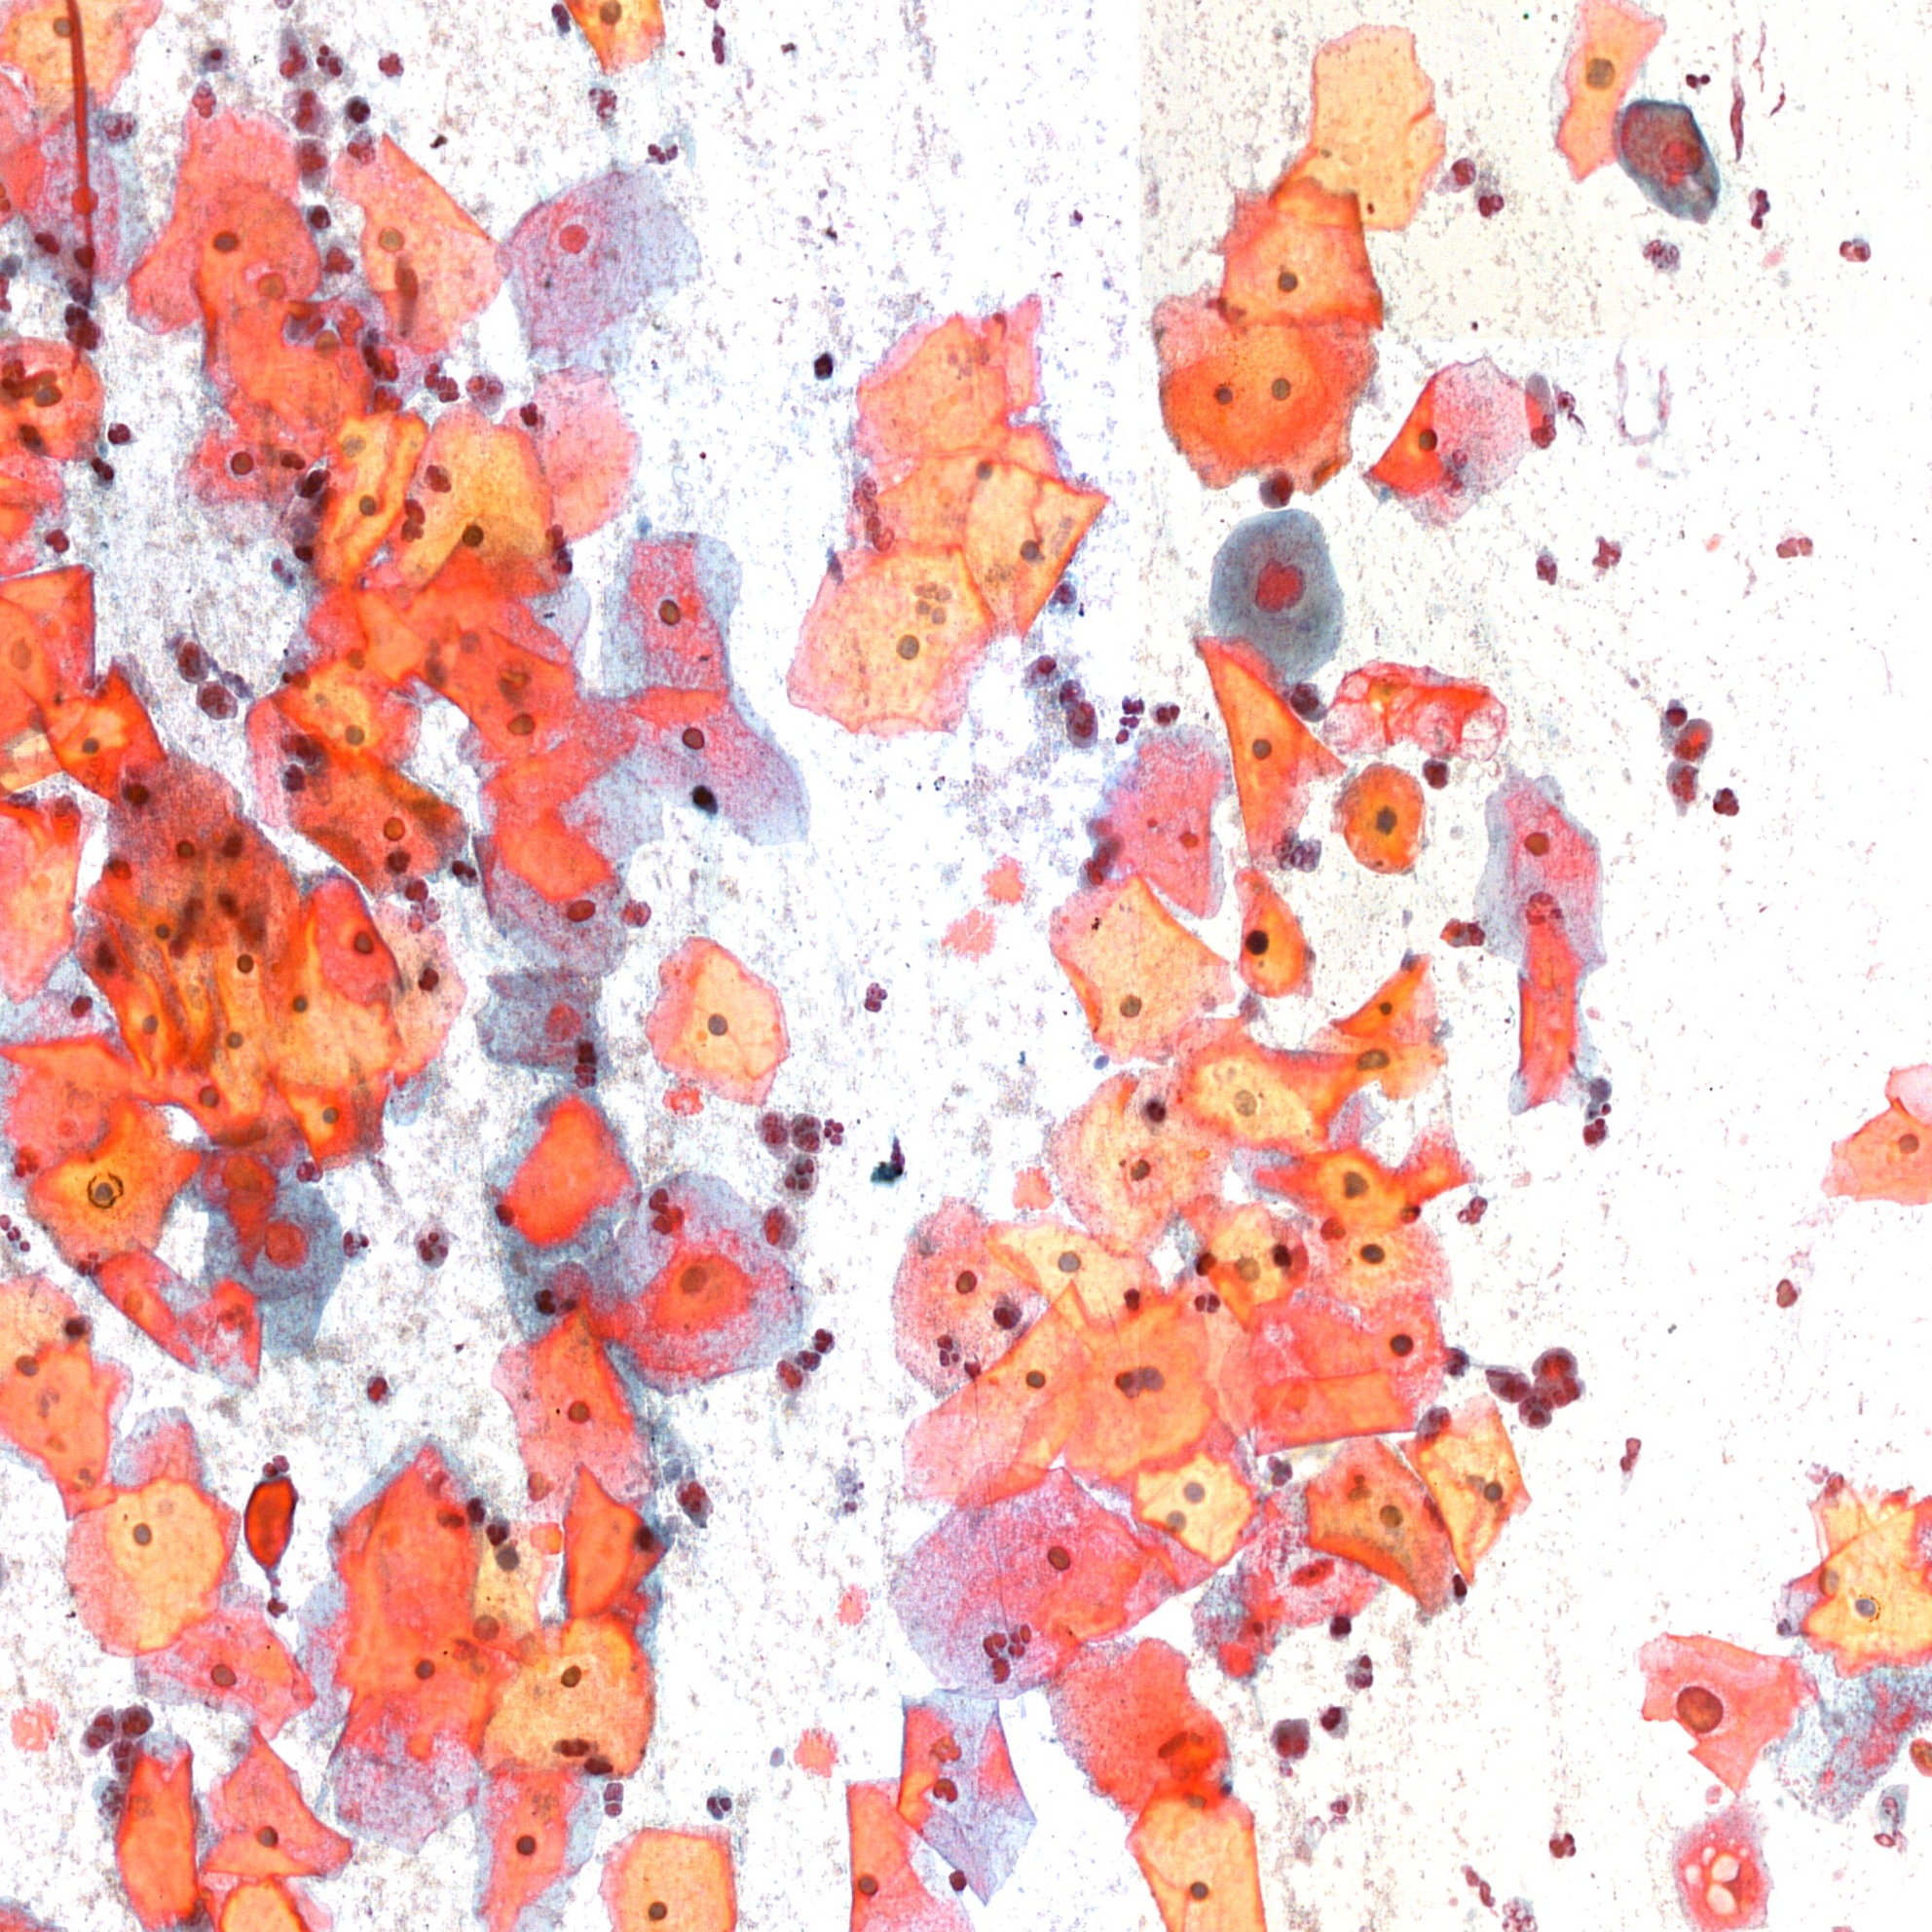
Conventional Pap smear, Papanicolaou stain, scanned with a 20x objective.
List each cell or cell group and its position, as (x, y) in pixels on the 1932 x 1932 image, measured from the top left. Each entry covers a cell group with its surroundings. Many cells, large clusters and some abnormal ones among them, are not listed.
Normal cells (NILM) at (410, 210)
Normal cells (NILM) at (601, 265)
Normal cells (NILM) at (1471, 429)
Normal cells (NILM) at (1551, 908)
Normal cells (NILM) at (717, 1021)
Normal cells (NILM) at (563, 1167)
Normal cells (NILM) at (963, 1281)
Normal cells (NILM) at (754, 1314)
Normal cells (NILM) at (1876, 1581)
Normal cells (NILM) at (929, 1808)
Normal cells (NILM) at (185, 1820)
Normal cells (NILM) at (315, 1889)